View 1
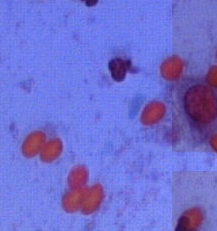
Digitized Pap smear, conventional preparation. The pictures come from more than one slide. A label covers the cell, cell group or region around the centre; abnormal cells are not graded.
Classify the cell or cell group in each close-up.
Classified as not suitable for evaluation.
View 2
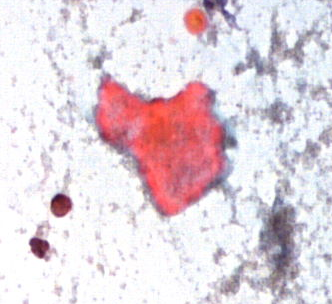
Seen here: not suitable for evaluation.
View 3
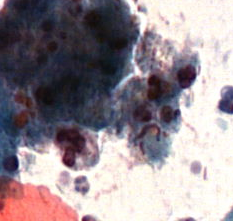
Classified as negative for intraepithelial lesion or malignancy (NILM).
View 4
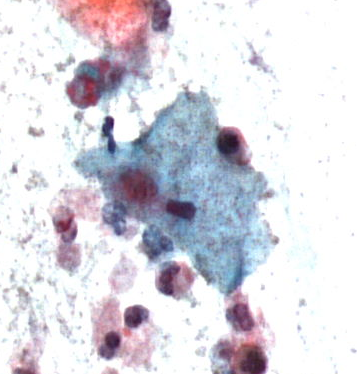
Read as negative for intraepithelial lesion or malignancy (NILM).
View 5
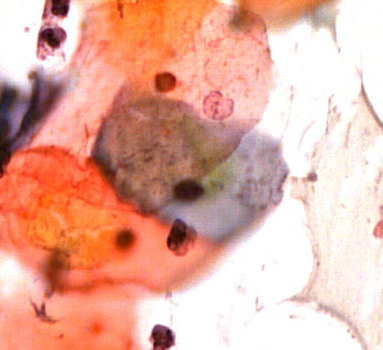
Interpretation: negative for intraepithelial lesion or malignancy (NILM).
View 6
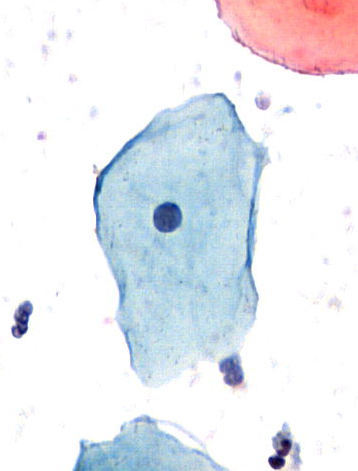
Classified as negative for intraepithelial lesion or malignancy (NILM).